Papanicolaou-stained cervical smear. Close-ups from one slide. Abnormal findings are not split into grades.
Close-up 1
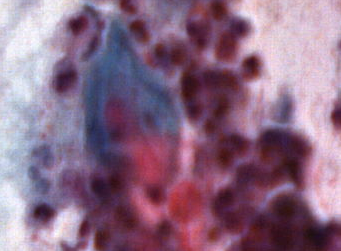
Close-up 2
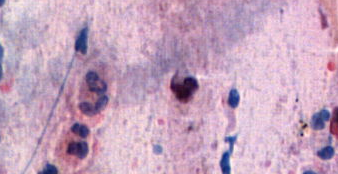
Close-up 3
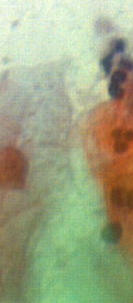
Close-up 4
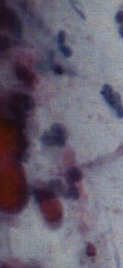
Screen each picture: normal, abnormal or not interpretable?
Close-up 1: unsuitable for assessment
Close-up 2: unsuitable for assessment
Close-up 3: unsuitable for assessment
Close-up 4: unsuitable for assessment